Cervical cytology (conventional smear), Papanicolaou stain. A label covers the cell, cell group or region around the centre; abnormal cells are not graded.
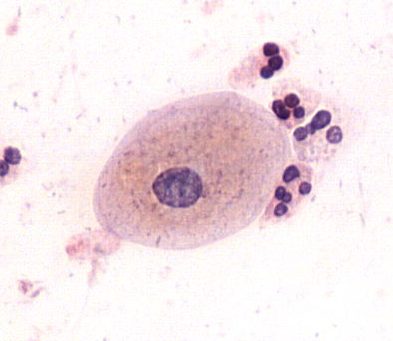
Screening result: abnormal cells (epithelial cell abnormality)